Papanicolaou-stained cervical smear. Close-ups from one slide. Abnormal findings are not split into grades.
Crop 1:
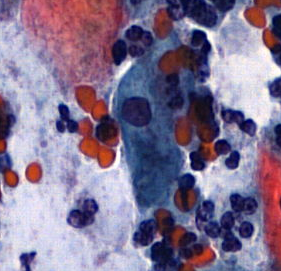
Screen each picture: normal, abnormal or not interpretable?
Seen here: normal cells (NILM).
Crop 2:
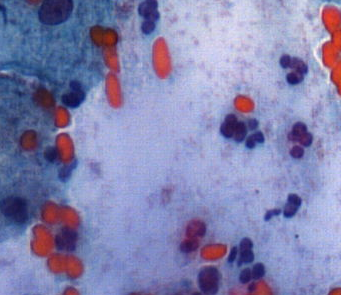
Read as not suitable for evaluation.